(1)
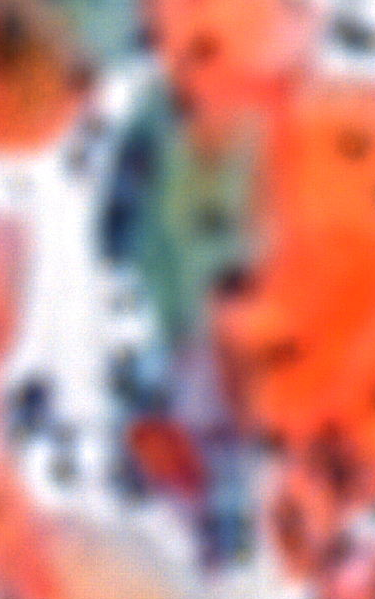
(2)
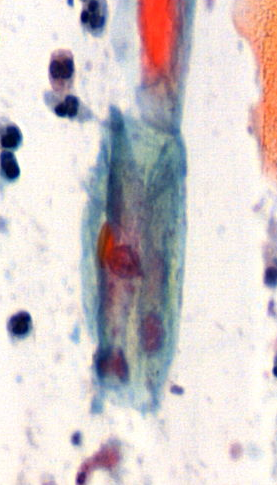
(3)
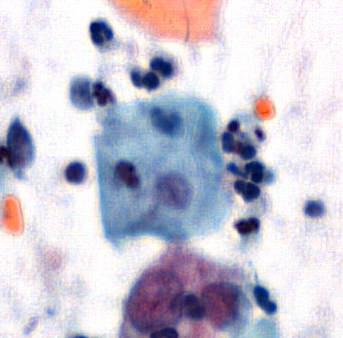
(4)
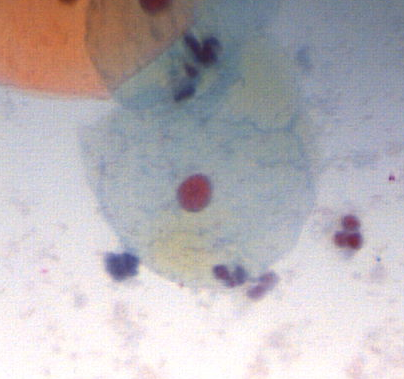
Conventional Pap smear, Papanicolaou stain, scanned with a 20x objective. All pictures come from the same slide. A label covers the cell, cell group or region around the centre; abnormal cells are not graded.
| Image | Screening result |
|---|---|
| 1 | unsuitable for assessment |
| 2 | no epithelial abnormality (NILM) |
| 3 | unsuitable for assessment |
| 4 | no epithelial abnormality (NILM) |